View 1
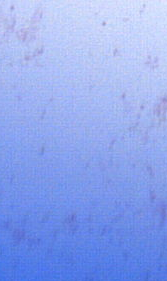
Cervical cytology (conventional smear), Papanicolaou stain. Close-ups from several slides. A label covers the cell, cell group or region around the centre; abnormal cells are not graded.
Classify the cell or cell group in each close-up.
Interpretation: not suitable for evaluation.
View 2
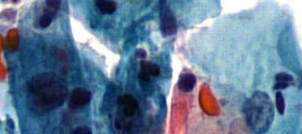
Read as epithelial cell abnormality.
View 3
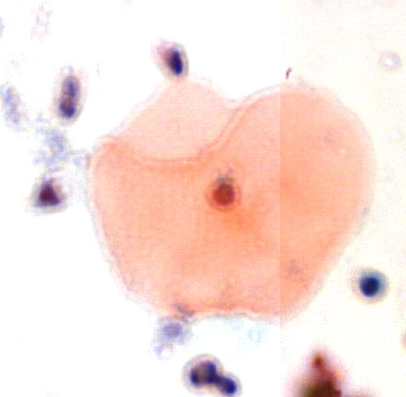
Interpretation: no epithelial abnormality (NILM).
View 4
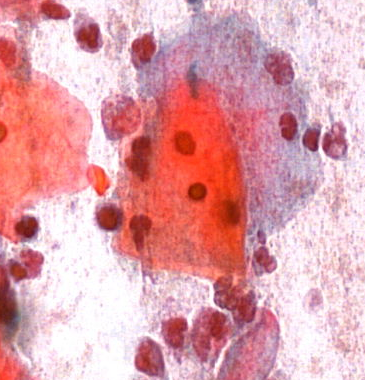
Seen here: no epithelial abnormality (NILM).
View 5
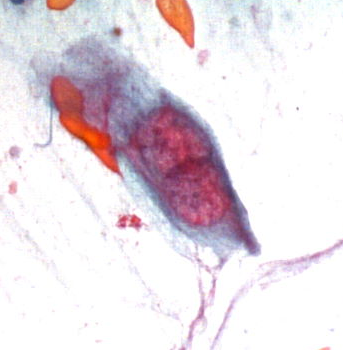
Seen here: epithelial cell abnormality.
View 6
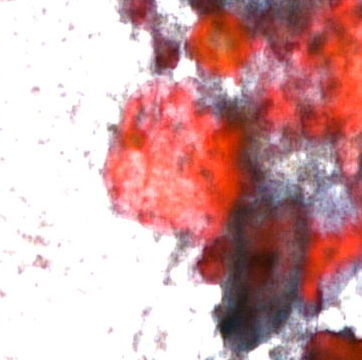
Classified as not suitable for evaluation.
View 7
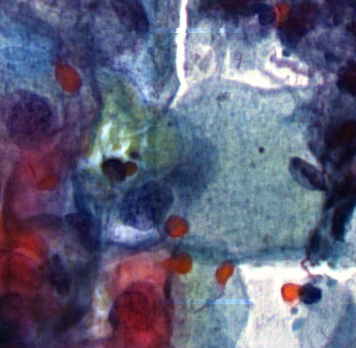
Classified as epithelial cell abnormality.
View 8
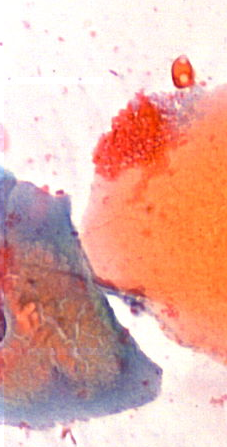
Interpretation: not suitable for evaluation.